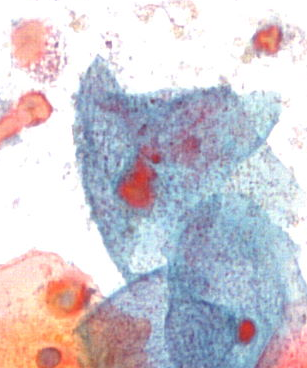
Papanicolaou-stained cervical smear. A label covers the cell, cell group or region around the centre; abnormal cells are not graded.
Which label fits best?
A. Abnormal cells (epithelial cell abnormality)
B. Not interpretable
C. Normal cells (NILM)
B. Not interpretable